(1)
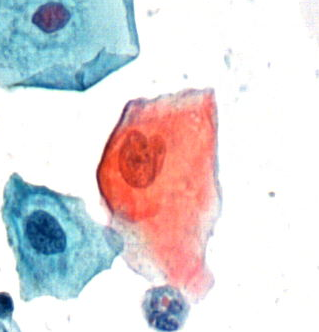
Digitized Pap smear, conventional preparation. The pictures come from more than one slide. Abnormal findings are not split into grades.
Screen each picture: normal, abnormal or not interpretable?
Read as abnormal epithelial cells.
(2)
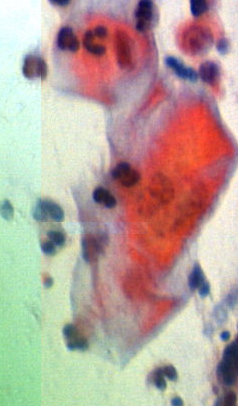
Interpretation: unsuitable for assessment.
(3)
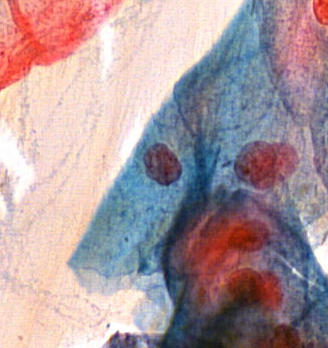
Seen here: negative for intraepithelial lesion or malignancy (NILM).
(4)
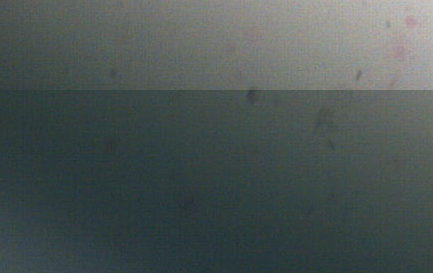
Read as unsuitable for assessment.
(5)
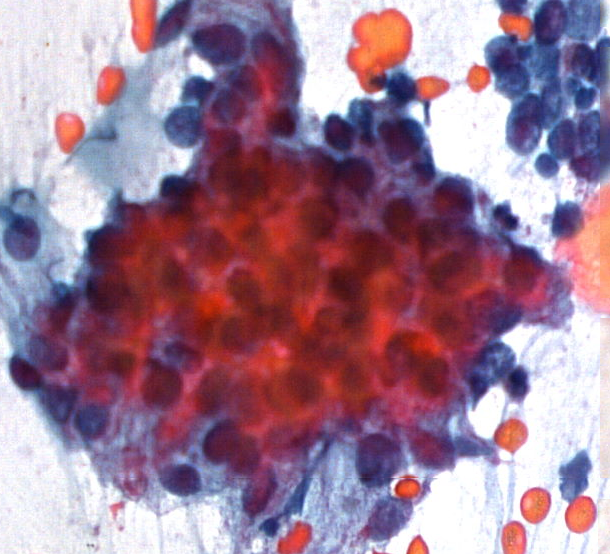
Read as abnormal epithelial cells.
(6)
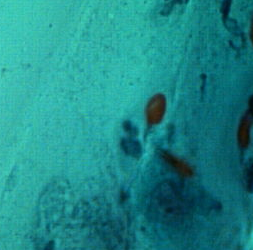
Interpretation: unsuitable for assessment.